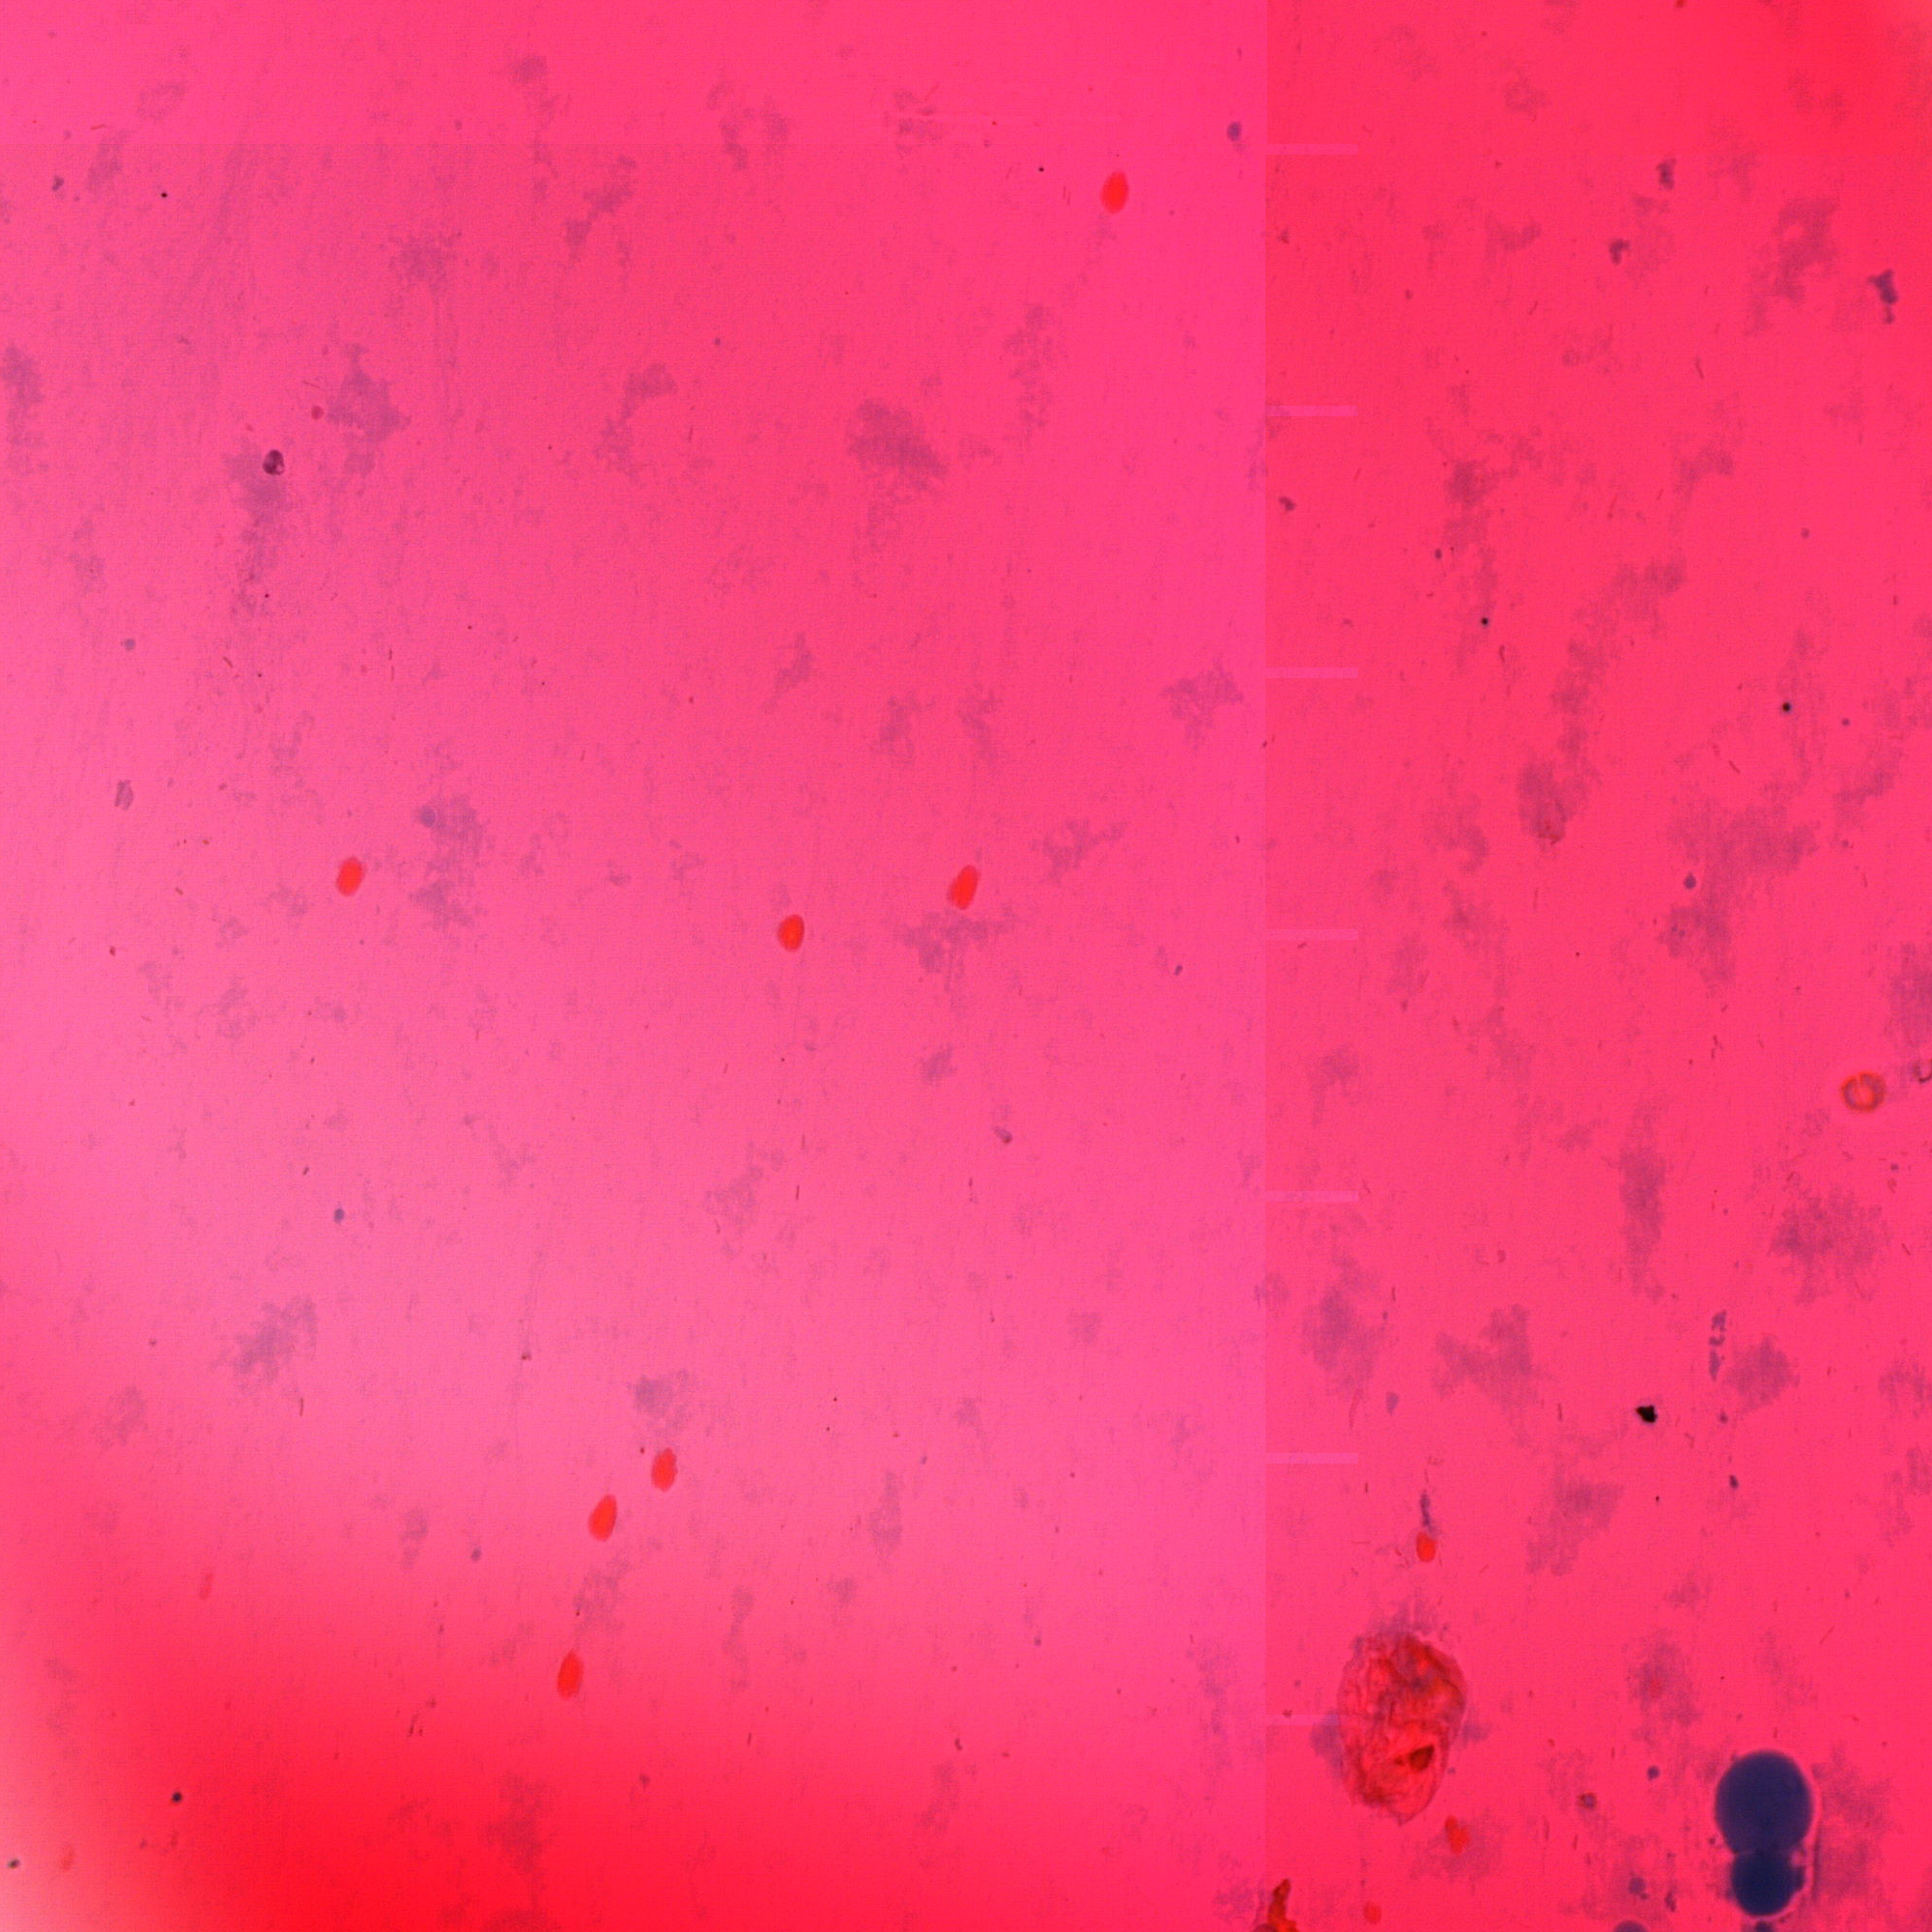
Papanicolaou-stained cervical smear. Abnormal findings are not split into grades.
Read as unsuitable for assessment.